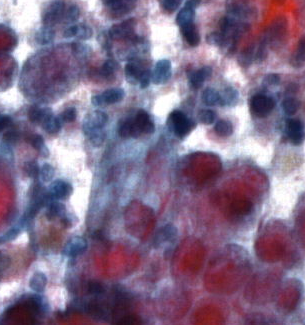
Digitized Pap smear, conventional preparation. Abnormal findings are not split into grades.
Read as abnormal cells (epithelial cell abnormality).